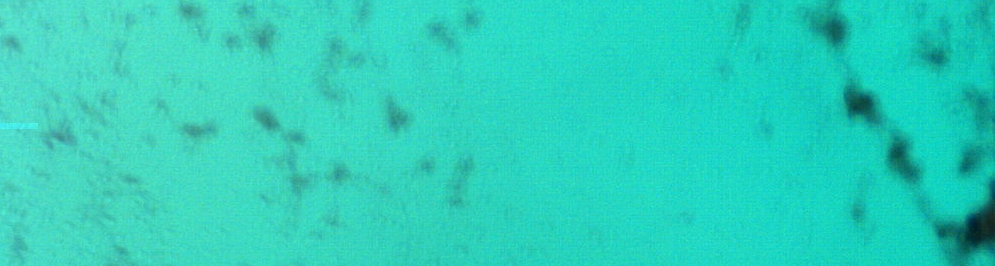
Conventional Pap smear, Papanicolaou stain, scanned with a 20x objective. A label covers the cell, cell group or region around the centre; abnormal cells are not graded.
Classified as not interpretable.